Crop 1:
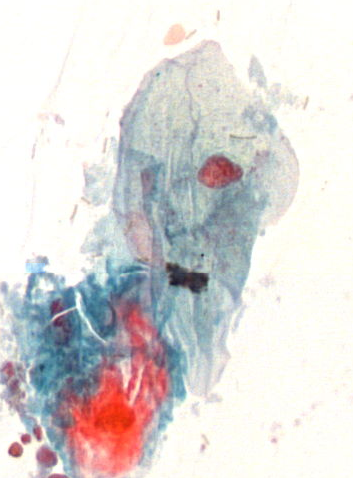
Cervical cytology (conventional smear), Papanicolaou stain.
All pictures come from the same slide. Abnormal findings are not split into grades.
Screening result: abnormal epithelial cells
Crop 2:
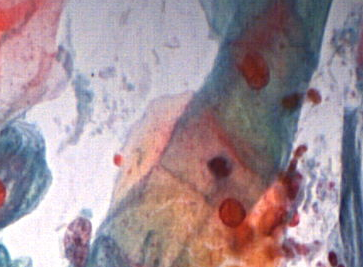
Screening result: no epithelial abnormality (NILM)